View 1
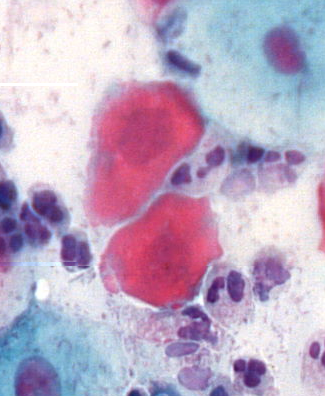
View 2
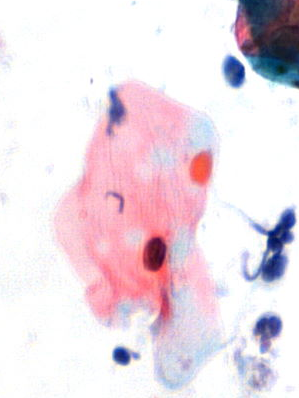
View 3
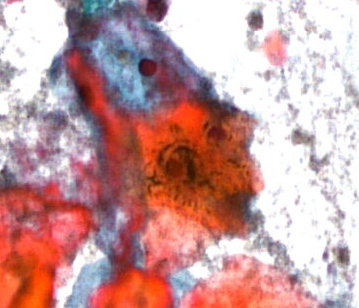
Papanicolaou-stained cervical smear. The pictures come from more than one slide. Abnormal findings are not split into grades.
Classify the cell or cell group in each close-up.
View 1: abnormal cells (epithelial cell abnormality)
View 2: normal cells (NILM)
View 3: not interpretable